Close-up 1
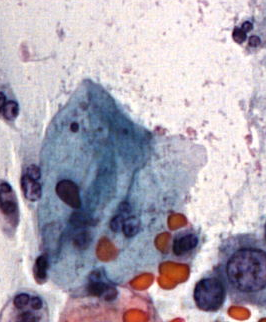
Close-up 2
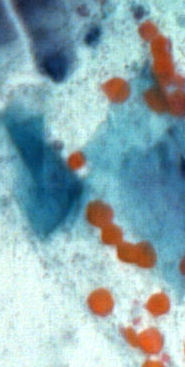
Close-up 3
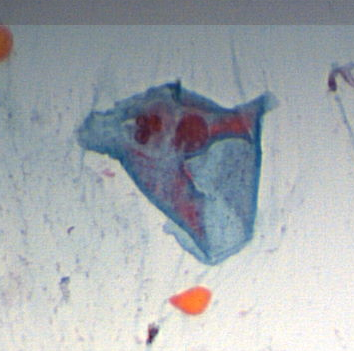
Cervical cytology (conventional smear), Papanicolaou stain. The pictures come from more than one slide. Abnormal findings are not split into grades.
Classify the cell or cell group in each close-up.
Close-up 1: not interpretable
Close-up 2: not interpretable
Close-up 3: no epithelial abnormality (NILM)